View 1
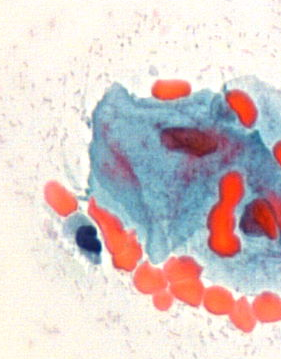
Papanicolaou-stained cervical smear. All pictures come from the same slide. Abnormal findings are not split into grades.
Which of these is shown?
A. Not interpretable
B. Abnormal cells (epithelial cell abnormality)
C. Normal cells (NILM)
B. Abnormal cells (epithelial cell abnormality)
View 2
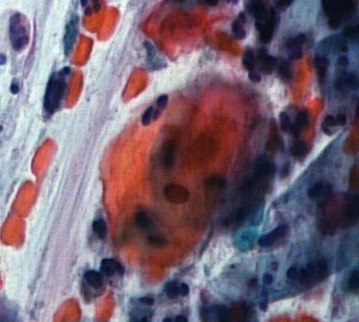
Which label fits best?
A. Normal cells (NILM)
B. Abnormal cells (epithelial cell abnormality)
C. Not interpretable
A. Normal cells (NILM)